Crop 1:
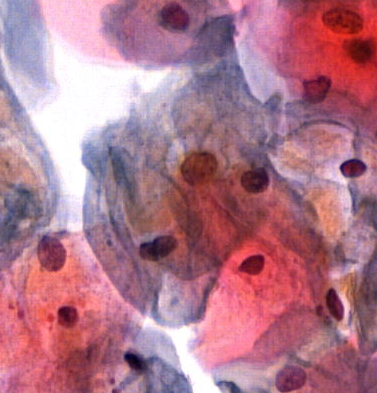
Digitized Pap smear, conventional preparation.
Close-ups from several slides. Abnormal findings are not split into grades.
Screening result: no epithelial abnormality (NILM)
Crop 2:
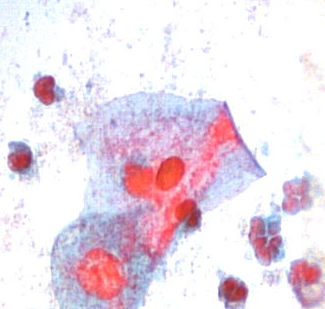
Screening result: no epithelial abnormality (NILM)
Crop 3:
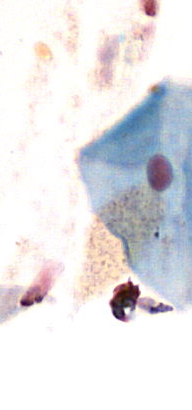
Screening result: no epithelial abnormality (NILM)
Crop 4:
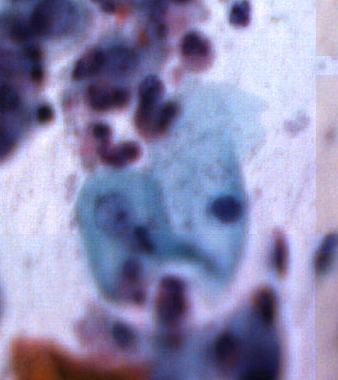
Screening result: not suitable for evaluation
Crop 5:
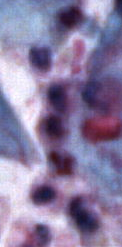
Screening result: not suitable for evaluation